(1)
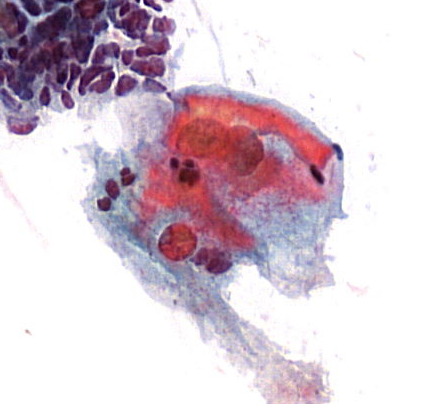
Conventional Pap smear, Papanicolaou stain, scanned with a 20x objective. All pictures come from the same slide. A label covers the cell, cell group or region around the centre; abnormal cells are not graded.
Interpretation: normal, NILM.
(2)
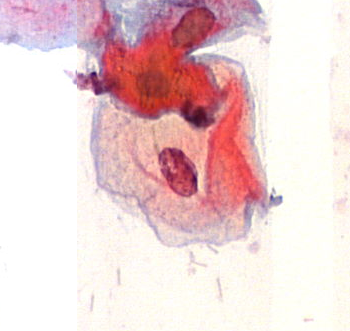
Read as normal, NILM.
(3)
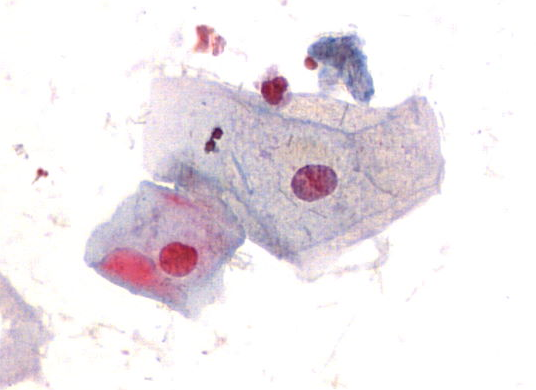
Classified as normal, NILM.
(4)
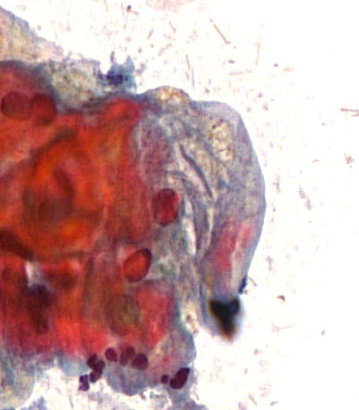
Normal, NILM.
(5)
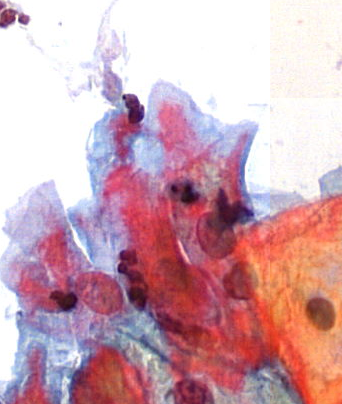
Read as normal, NILM.